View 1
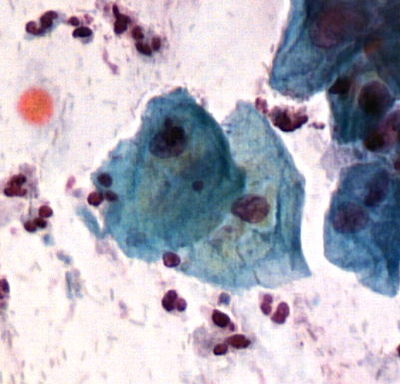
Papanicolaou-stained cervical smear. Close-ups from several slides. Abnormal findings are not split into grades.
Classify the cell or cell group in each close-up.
No epithelial abnormality (NILM).
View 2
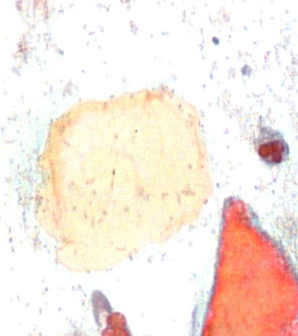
Interpretation: unsuitable for assessment.
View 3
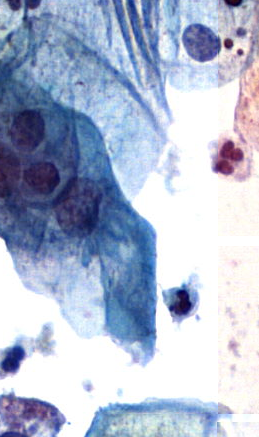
Seen here: epithelial cell abnormality.
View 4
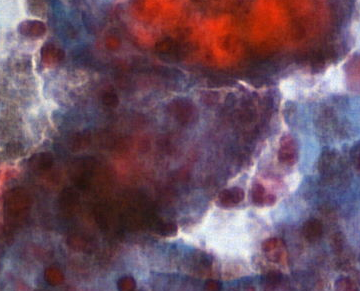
Unsuitable for assessment.
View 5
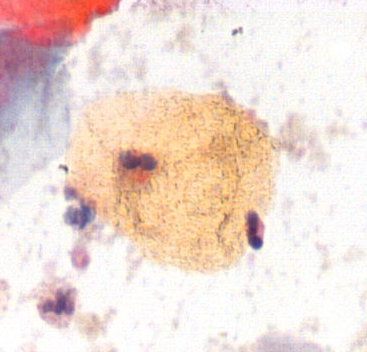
Interpretation: no epithelial abnormality (NILM).